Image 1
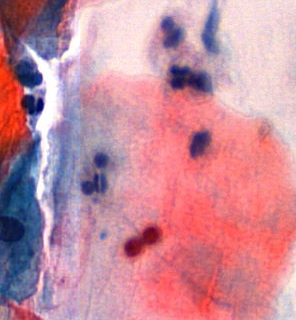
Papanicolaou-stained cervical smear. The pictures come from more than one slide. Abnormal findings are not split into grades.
{"screening_result": "not interpretable"}
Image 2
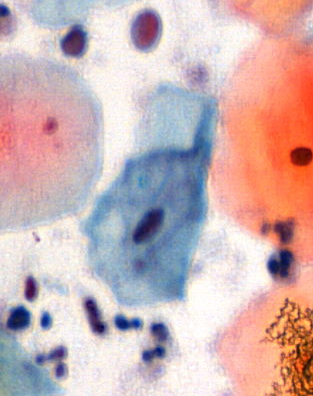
{"screening_result": "normal cells (NILM)"}
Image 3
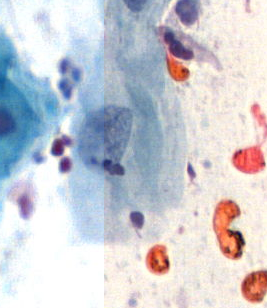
{"screening_result": "abnormal cells (epithelial cell abnormality)"}
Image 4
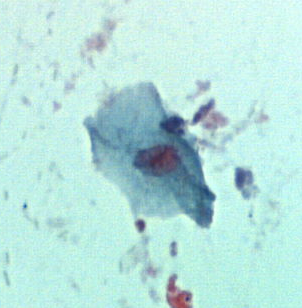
{"screening_result": "normal cells (NILM)"}